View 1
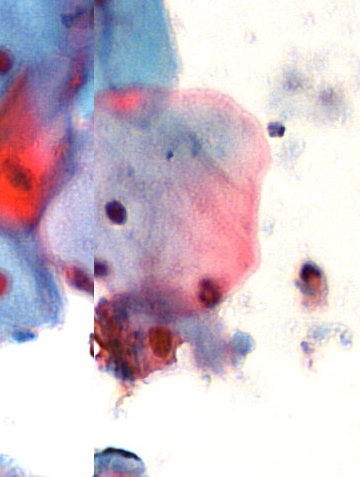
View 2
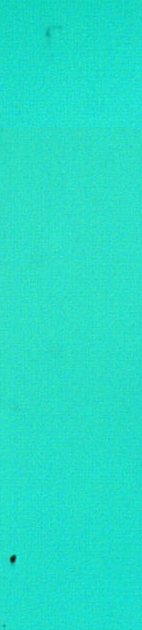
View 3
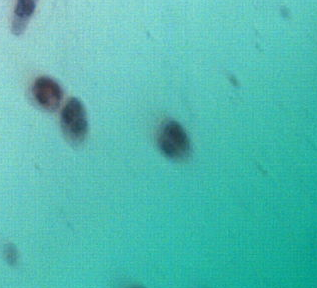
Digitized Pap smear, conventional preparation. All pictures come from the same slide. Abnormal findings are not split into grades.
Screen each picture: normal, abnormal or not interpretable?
View 1: unsuitable for assessment
View 2: unsuitable for assessment
View 3: unsuitable for assessment